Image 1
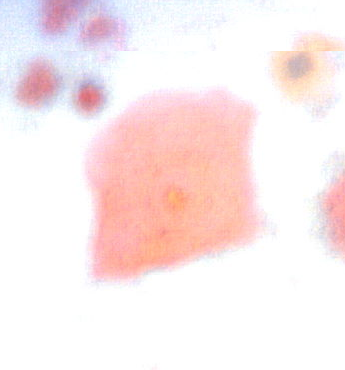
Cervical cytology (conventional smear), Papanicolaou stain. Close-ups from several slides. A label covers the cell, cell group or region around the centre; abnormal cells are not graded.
Unsuitable for assessment.
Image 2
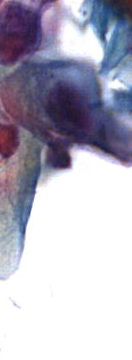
Classified as negative for intraepithelial lesion or malignancy (NILM).
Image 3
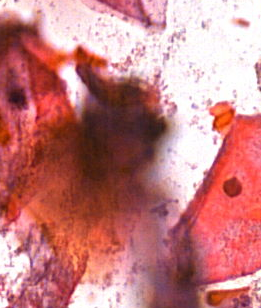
Read as unsuitable for assessment.
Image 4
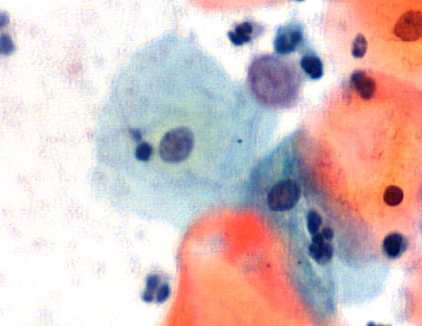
Negative for intraepithelial lesion or malignancy (NILM).
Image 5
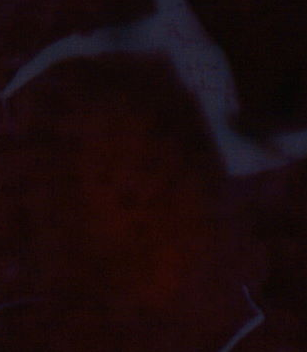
Interpretation: unsuitable for assessment.
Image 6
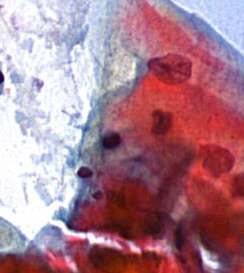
Seen here: negative for intraepithelial lesion or malignancy (NILM).